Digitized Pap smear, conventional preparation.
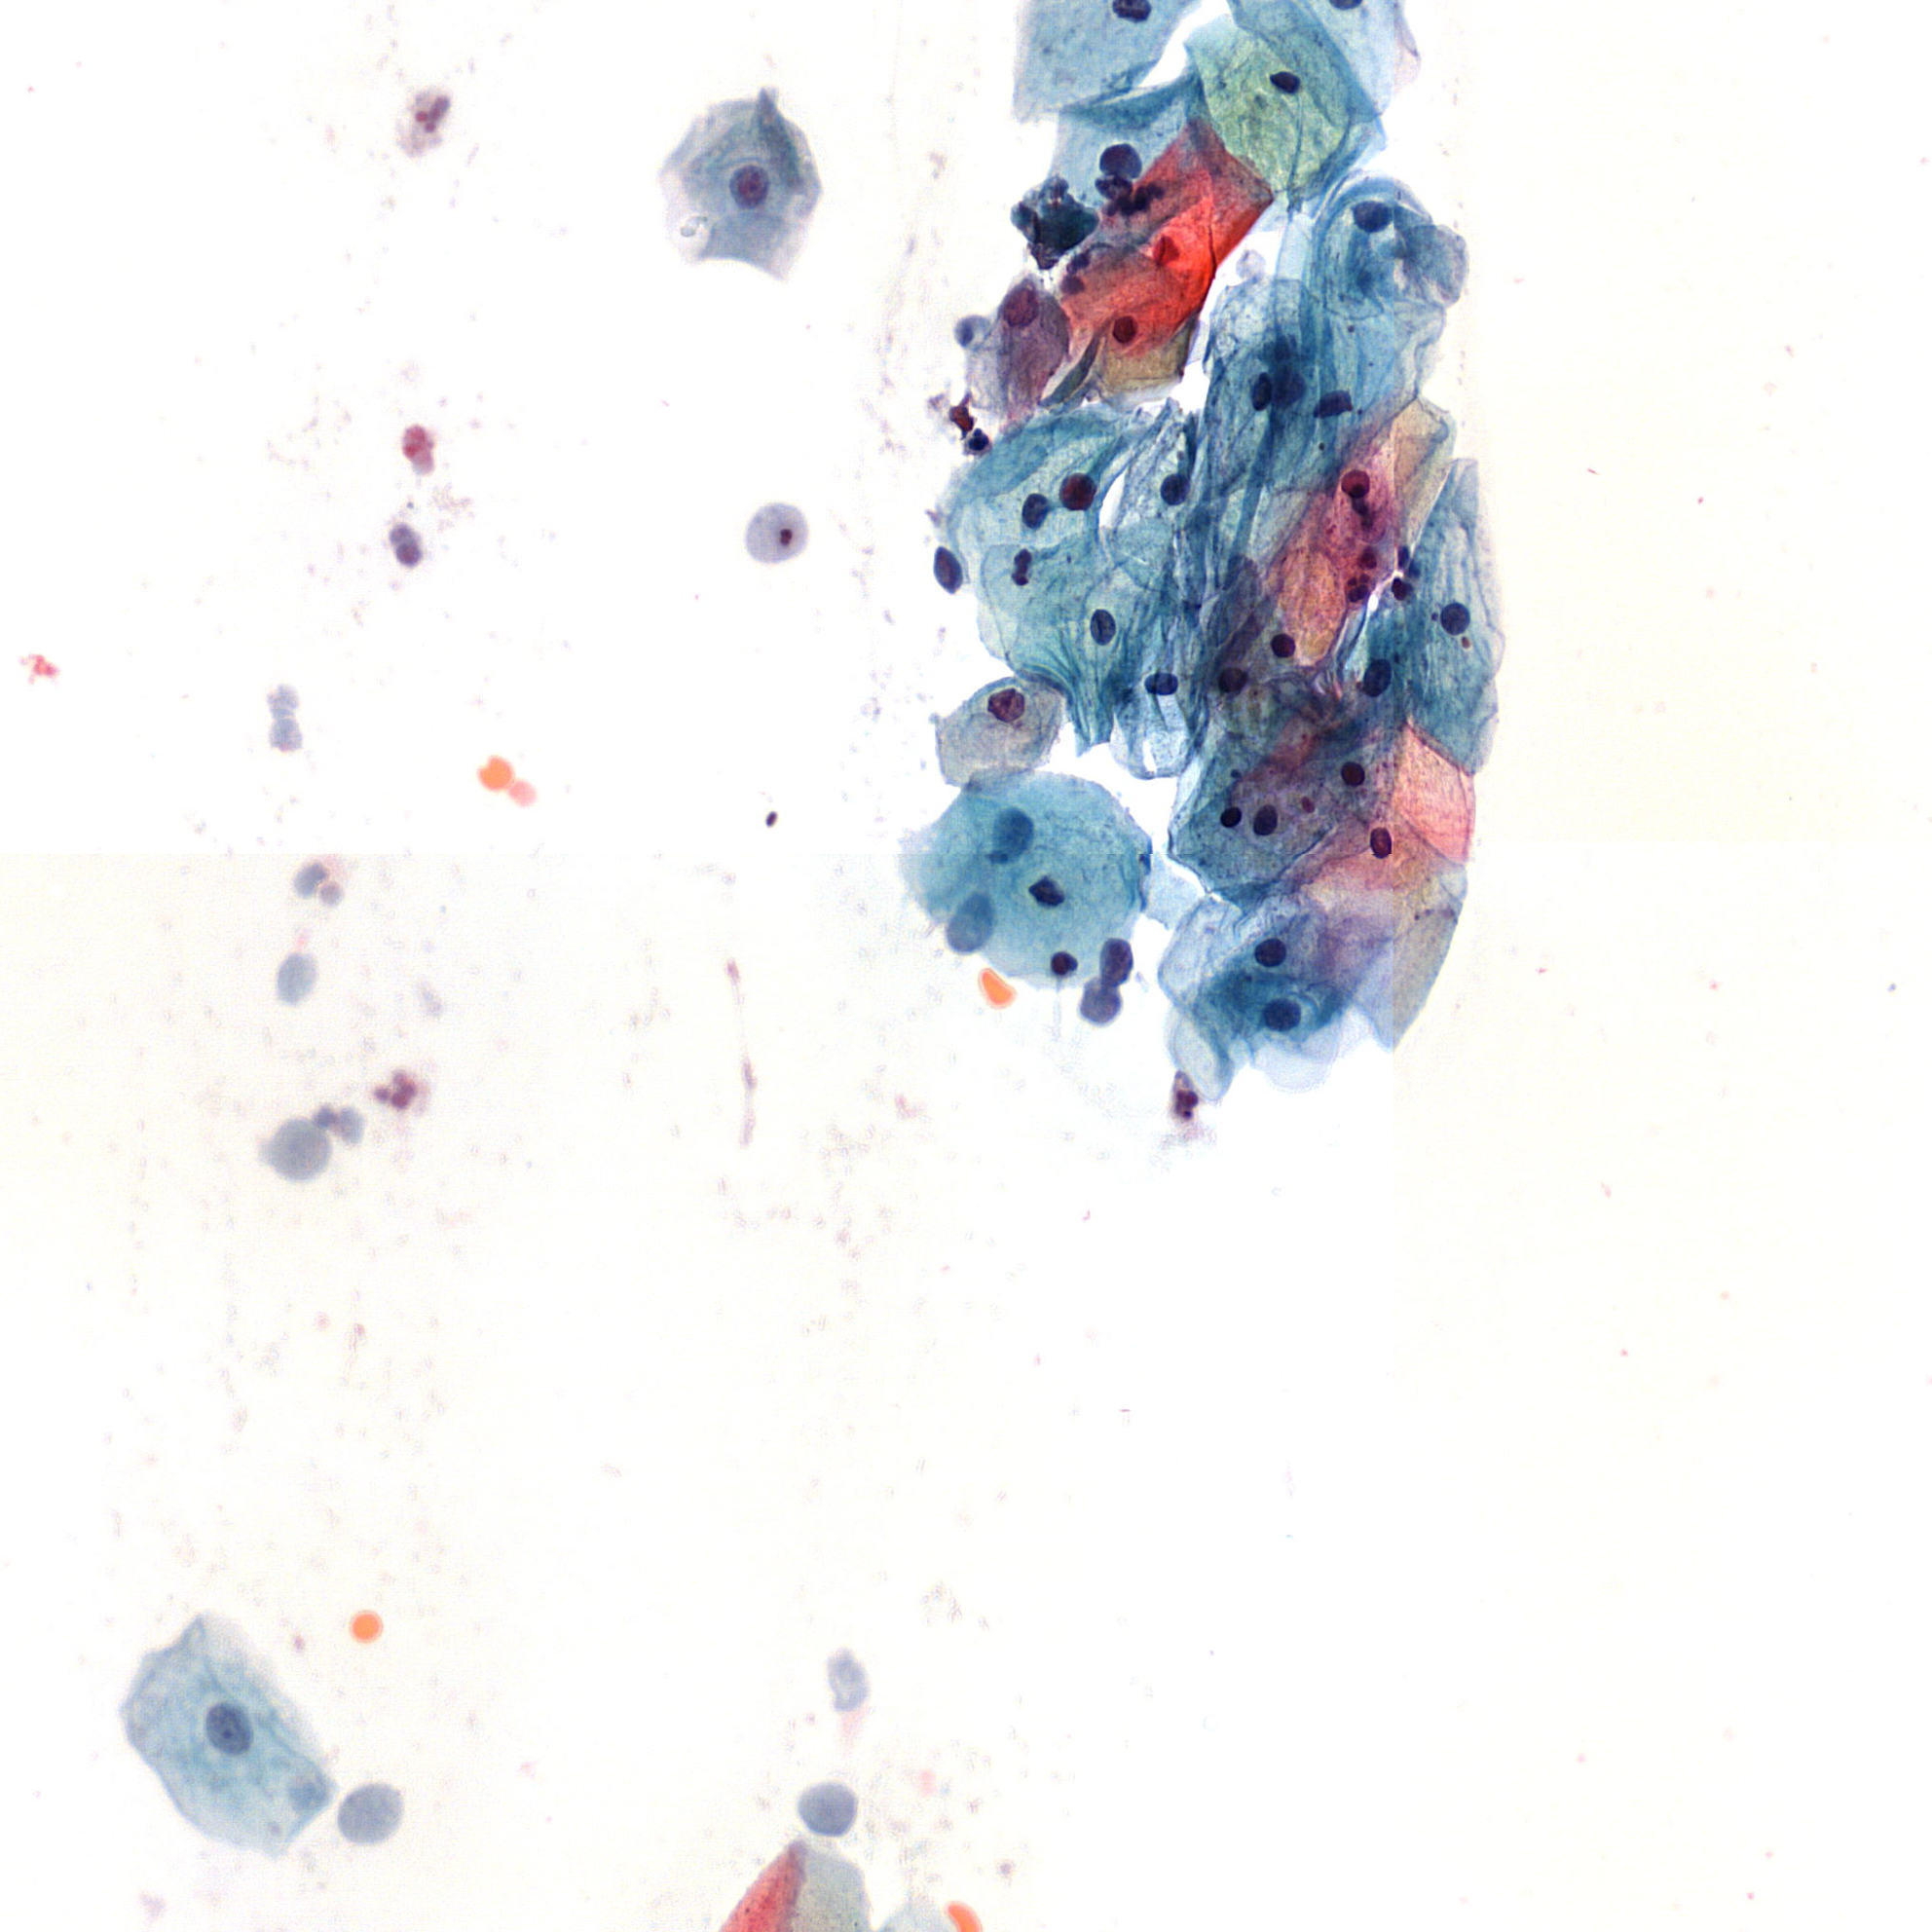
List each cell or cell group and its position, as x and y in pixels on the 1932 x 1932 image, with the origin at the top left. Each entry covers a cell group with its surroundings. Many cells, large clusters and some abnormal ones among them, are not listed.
- x=751, y=187: negative for intraepithelial lesion or malignancy (NILM)
- x=1029, y=883: negative for intraepithelial lesion or malignancy (NILM)
- x=231, y=1740: negative for intraepithelial lesion or malignancy (NILM)